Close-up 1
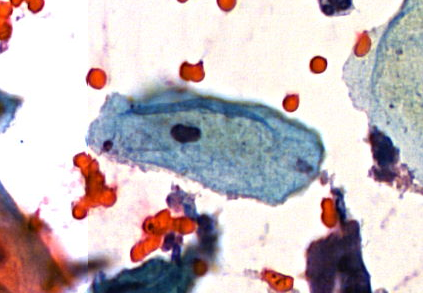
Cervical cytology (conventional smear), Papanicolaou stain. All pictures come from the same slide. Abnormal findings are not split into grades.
Screening result: negative for intraepithelial lesion or malignancy (NILM)
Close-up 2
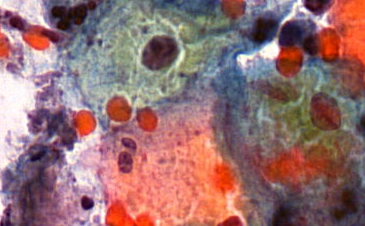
Screening result: negative for intraepithelial lesion or malignancy (NILM)
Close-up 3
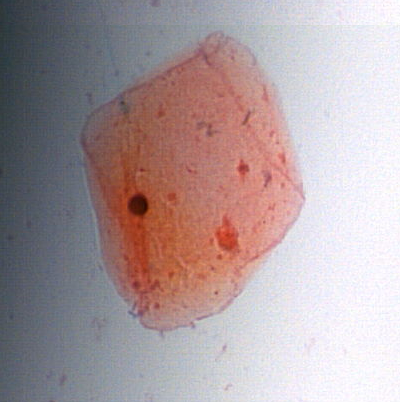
Screening result: negative for intraepithelial lesion or malignancy (NILM)
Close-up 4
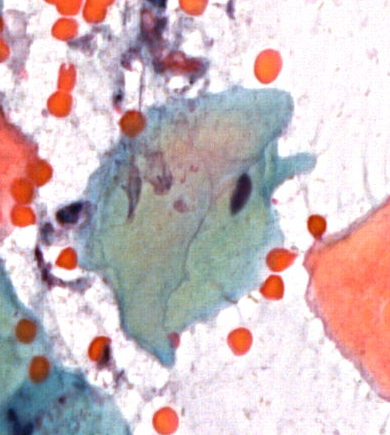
Screening result: negative for intraepithelial lesion or malignancy (NILM)
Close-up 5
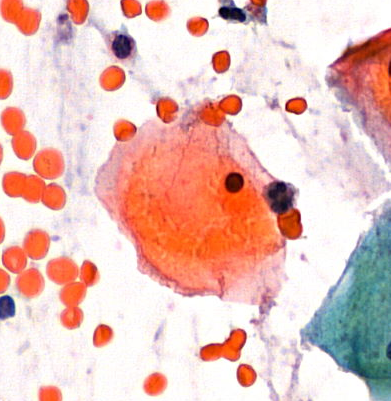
Screening result: negative for intraepithelial lesion or malignancy (NILM)